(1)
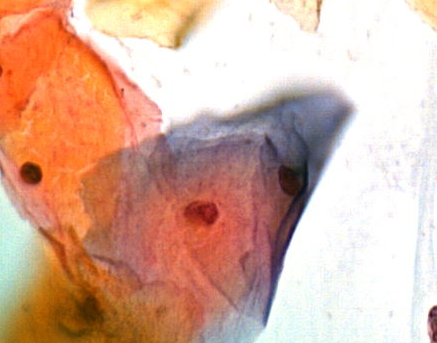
Digitized Pap smear, conventional preparation.
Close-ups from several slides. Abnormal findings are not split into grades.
{"screening_result": "normal cells (NILM)"}
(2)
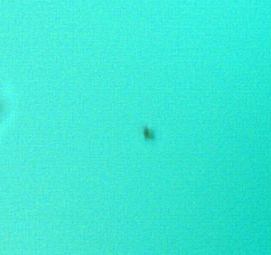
{"screening_result": "not interpretable"}
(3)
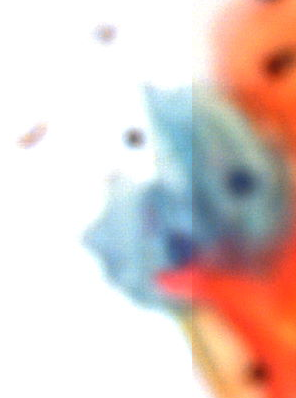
{"screening_result": "not interpretable"}